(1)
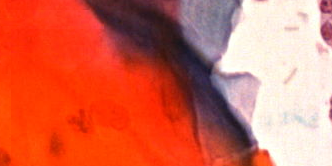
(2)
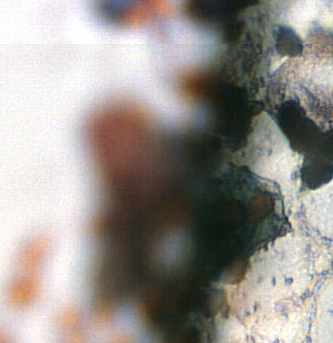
Digitized Pap smear, conventional preparation.
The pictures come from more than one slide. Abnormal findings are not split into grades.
Image 1: not suitable for evaluation
Image 2: not suitable for evaluation